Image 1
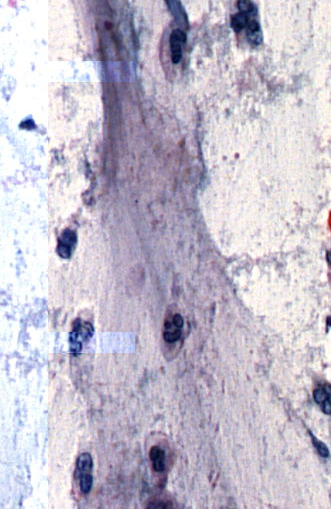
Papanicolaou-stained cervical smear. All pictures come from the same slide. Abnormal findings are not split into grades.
Screening result: unsuitable for assessment
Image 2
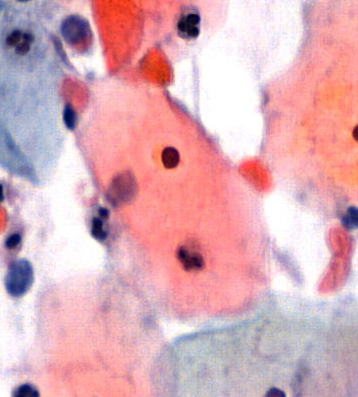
Screening result: no epithelial abnormality (NILM)
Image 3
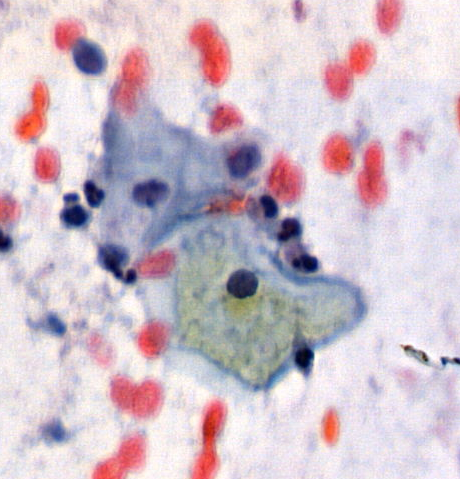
Screening result: no epithelial abnormality (NILM)
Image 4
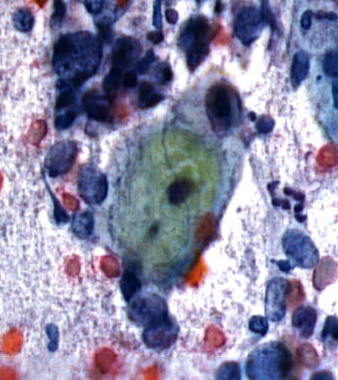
Screening result: no epithelial abnormality (NILM)
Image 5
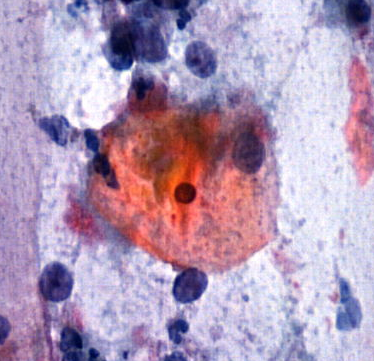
Screening result: no epithelial abnormality (NILM)